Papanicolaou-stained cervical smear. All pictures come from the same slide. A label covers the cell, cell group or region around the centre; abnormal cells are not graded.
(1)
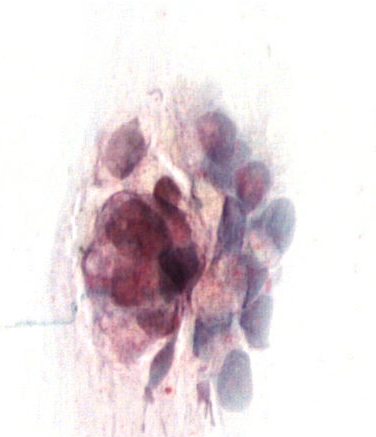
Screening result: normal, NILM
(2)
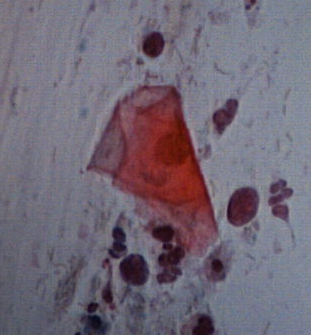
Screening result: normal, NILM
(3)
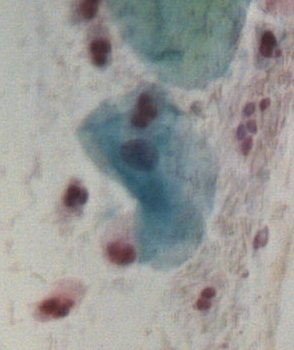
Screening result: normal, NILM
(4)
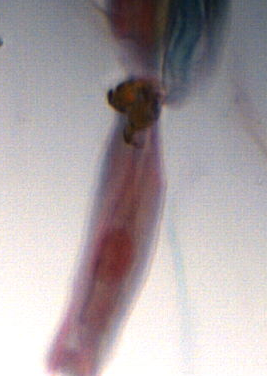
Screening result: normal, NILM
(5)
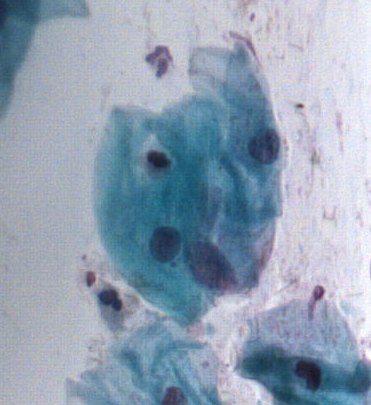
Screening result: normal, NILM
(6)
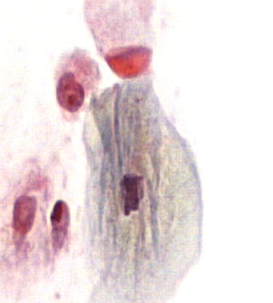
Screening result: normal, NILM
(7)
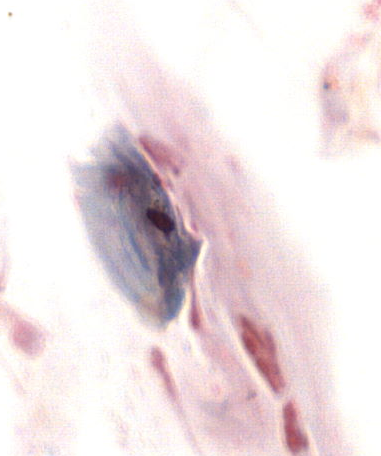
Screening result: normal, NILM
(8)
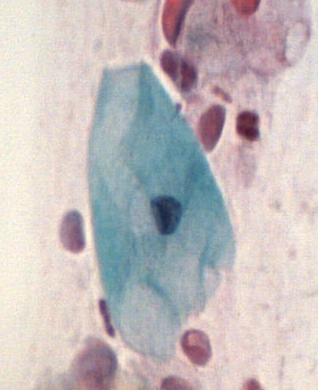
Screening result: normal, NILM